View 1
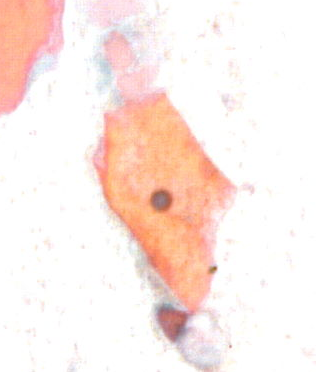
Digitized Pap smear, conventional preparation.
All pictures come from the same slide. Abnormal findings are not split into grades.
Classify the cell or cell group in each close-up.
Seen here: no epithelial abnormality (NILM).
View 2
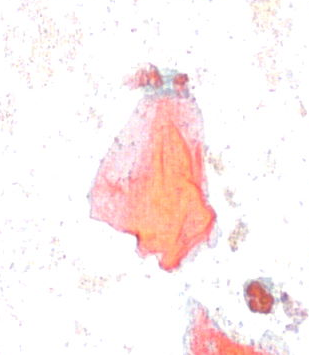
Seen here: not suitable for evaluation.
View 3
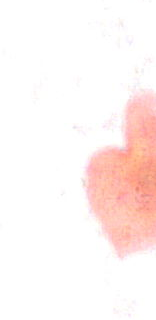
Classified as not suitable for evaluation.
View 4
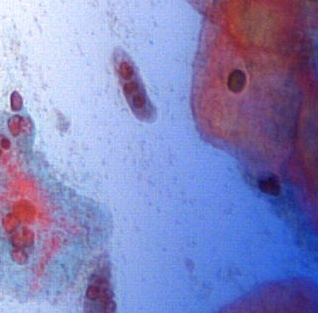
Seen here: not suitable for evaluation.
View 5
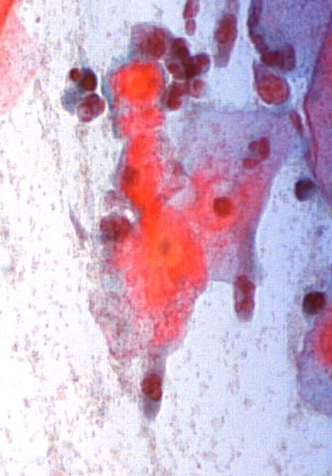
Seen here: no epithelial abnormality (NILM).